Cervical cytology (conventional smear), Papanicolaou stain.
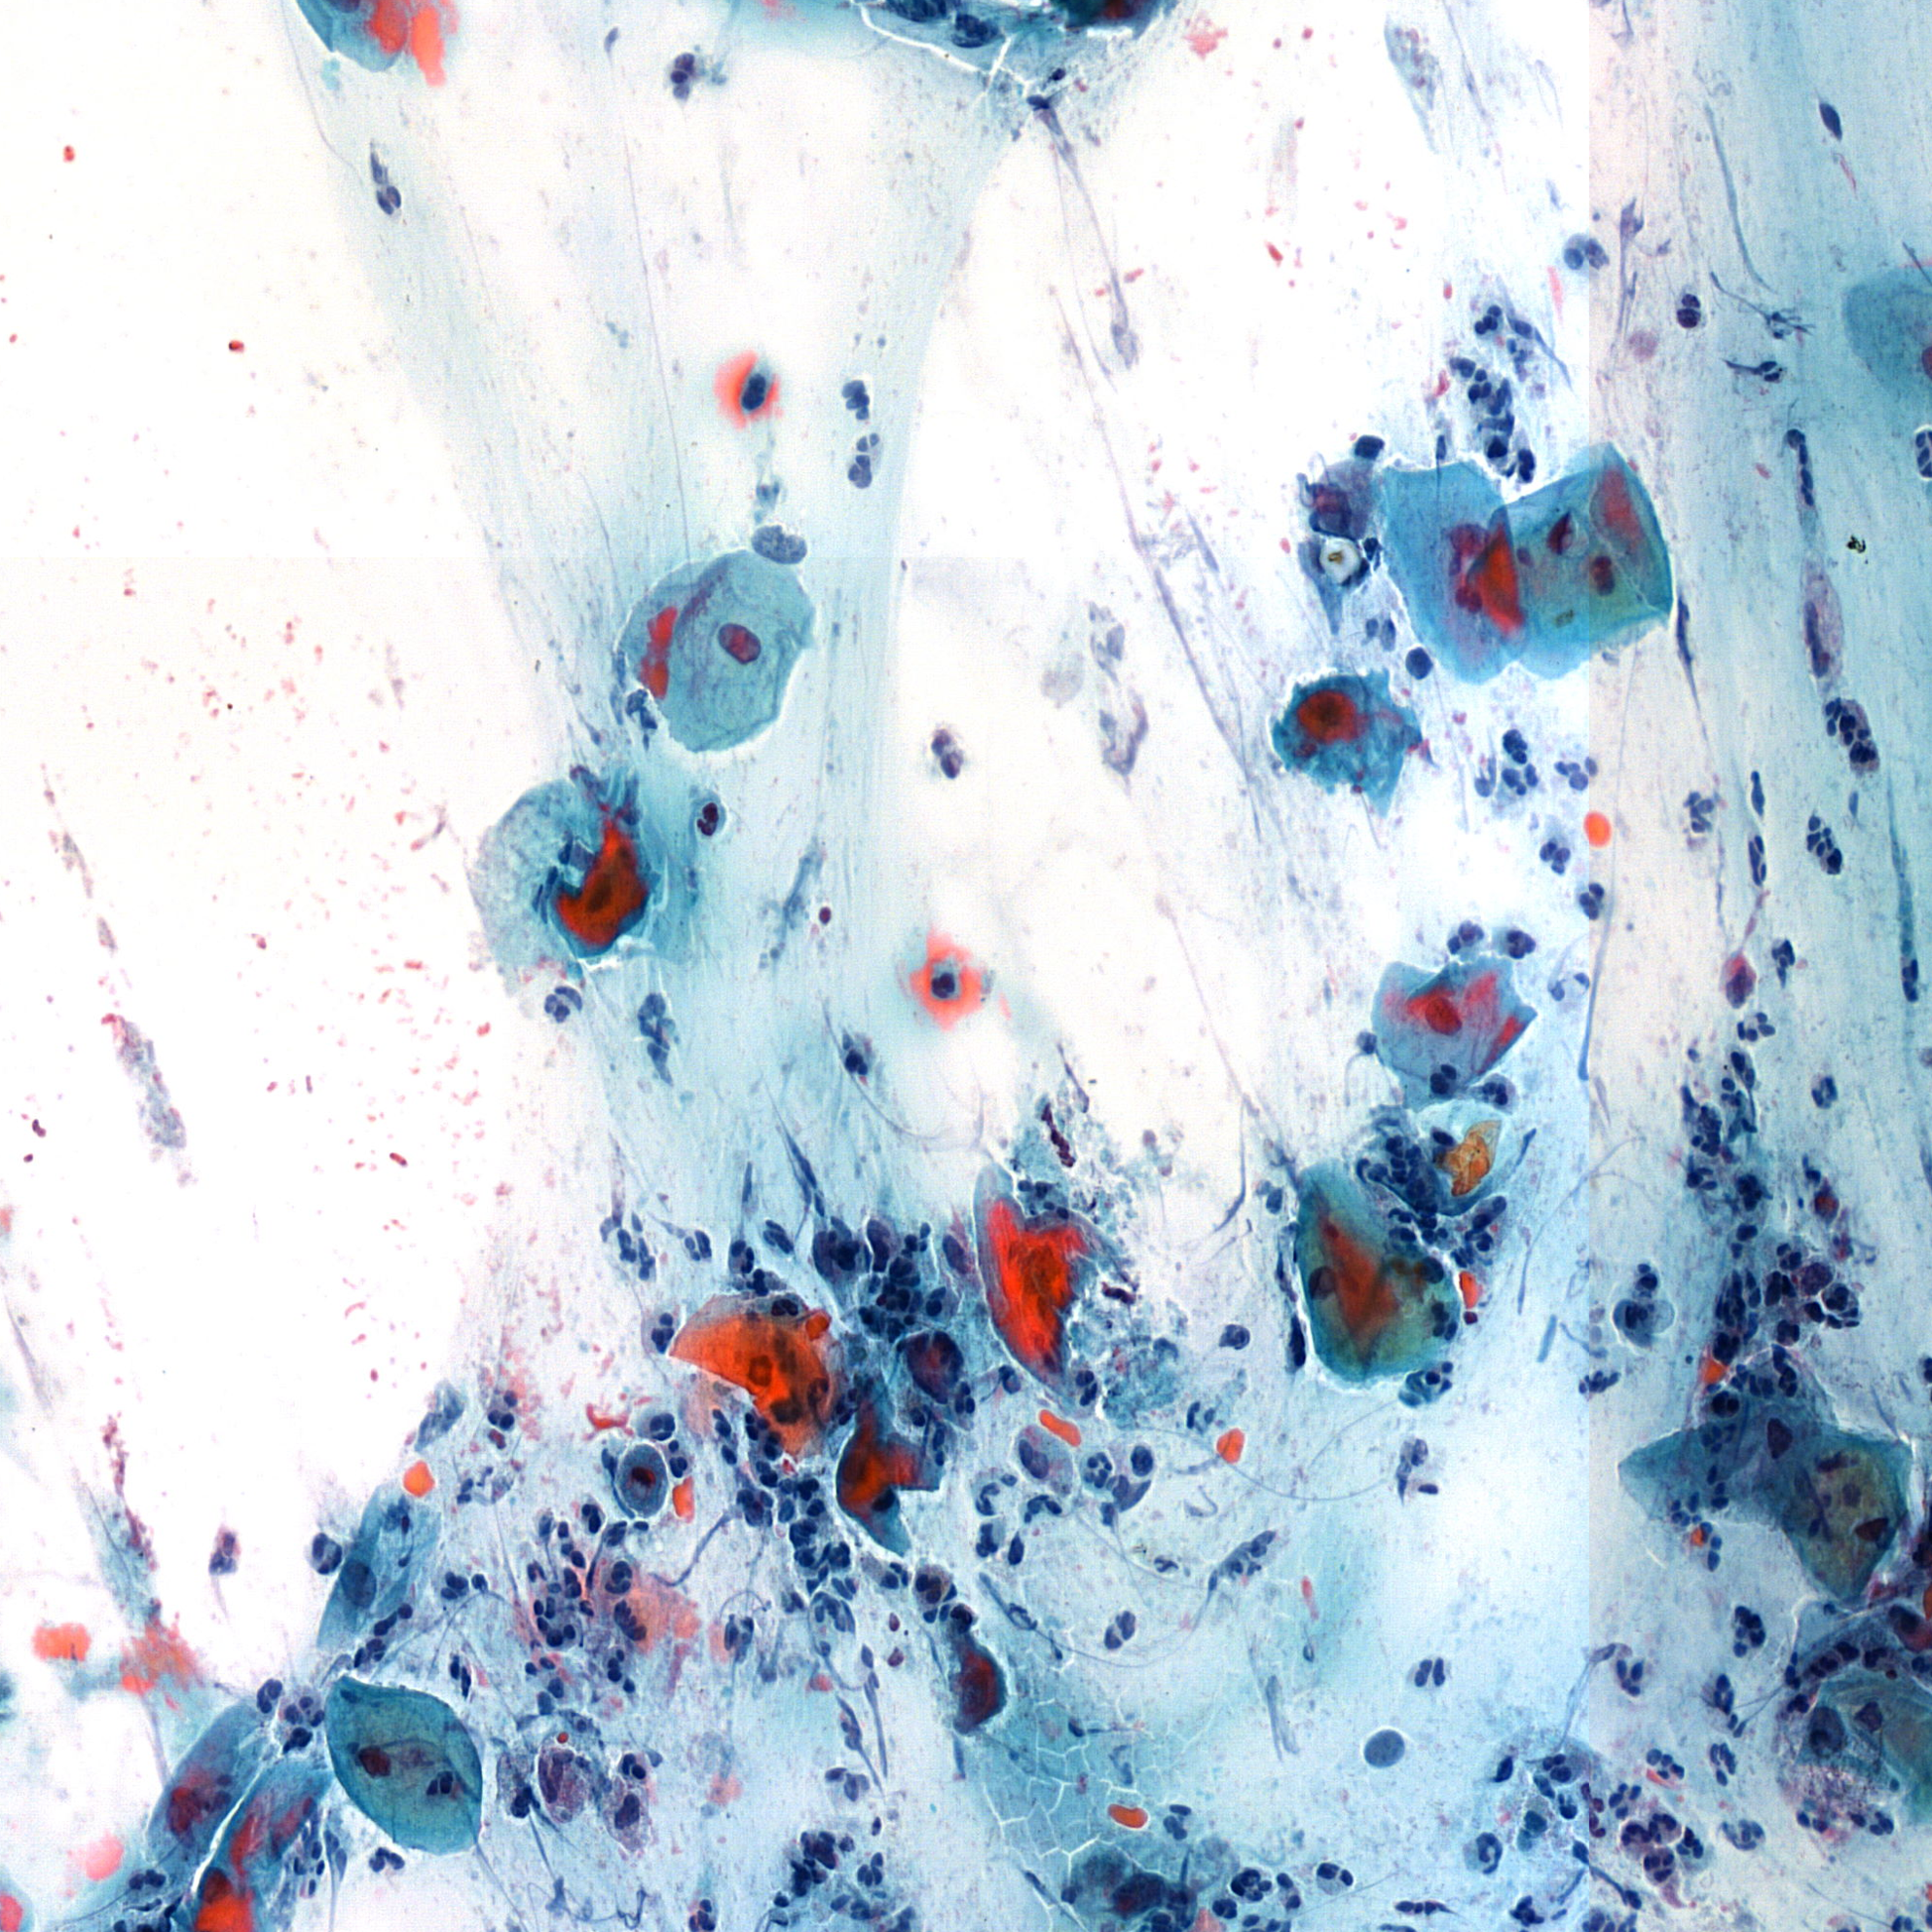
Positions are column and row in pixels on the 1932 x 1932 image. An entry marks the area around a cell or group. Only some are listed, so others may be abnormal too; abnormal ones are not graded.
- column 1485, row 564: normal, NILM
- column 736, row 646: normal, NILM
- column 1060, row 1273: abnormal epithelial cells
- column 1728, row 1444: normal, NILM
- column 377, row 1584: normal, NILM